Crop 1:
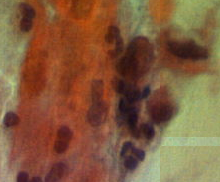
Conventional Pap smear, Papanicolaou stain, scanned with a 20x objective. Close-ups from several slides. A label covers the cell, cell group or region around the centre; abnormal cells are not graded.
Seen here: not interpretable.
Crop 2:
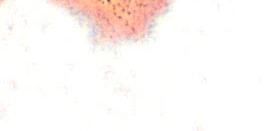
Seen here: not interpretable.
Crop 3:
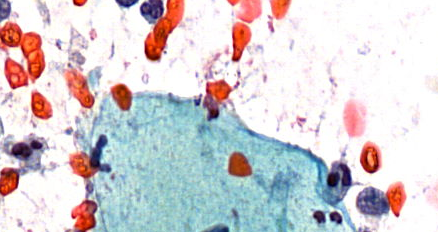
Read as not interpretable.
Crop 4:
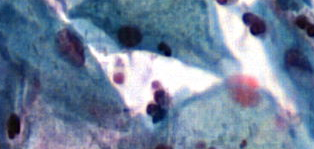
Read as normal, NILM.
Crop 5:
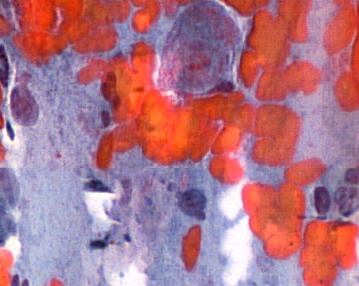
Epithelial cell abnormality.
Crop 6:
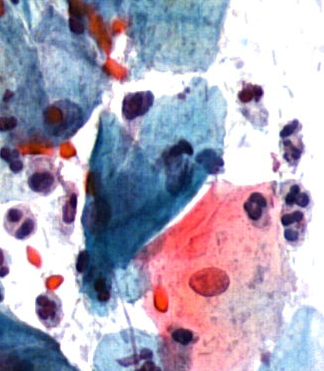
Epithelial cell abnormality.